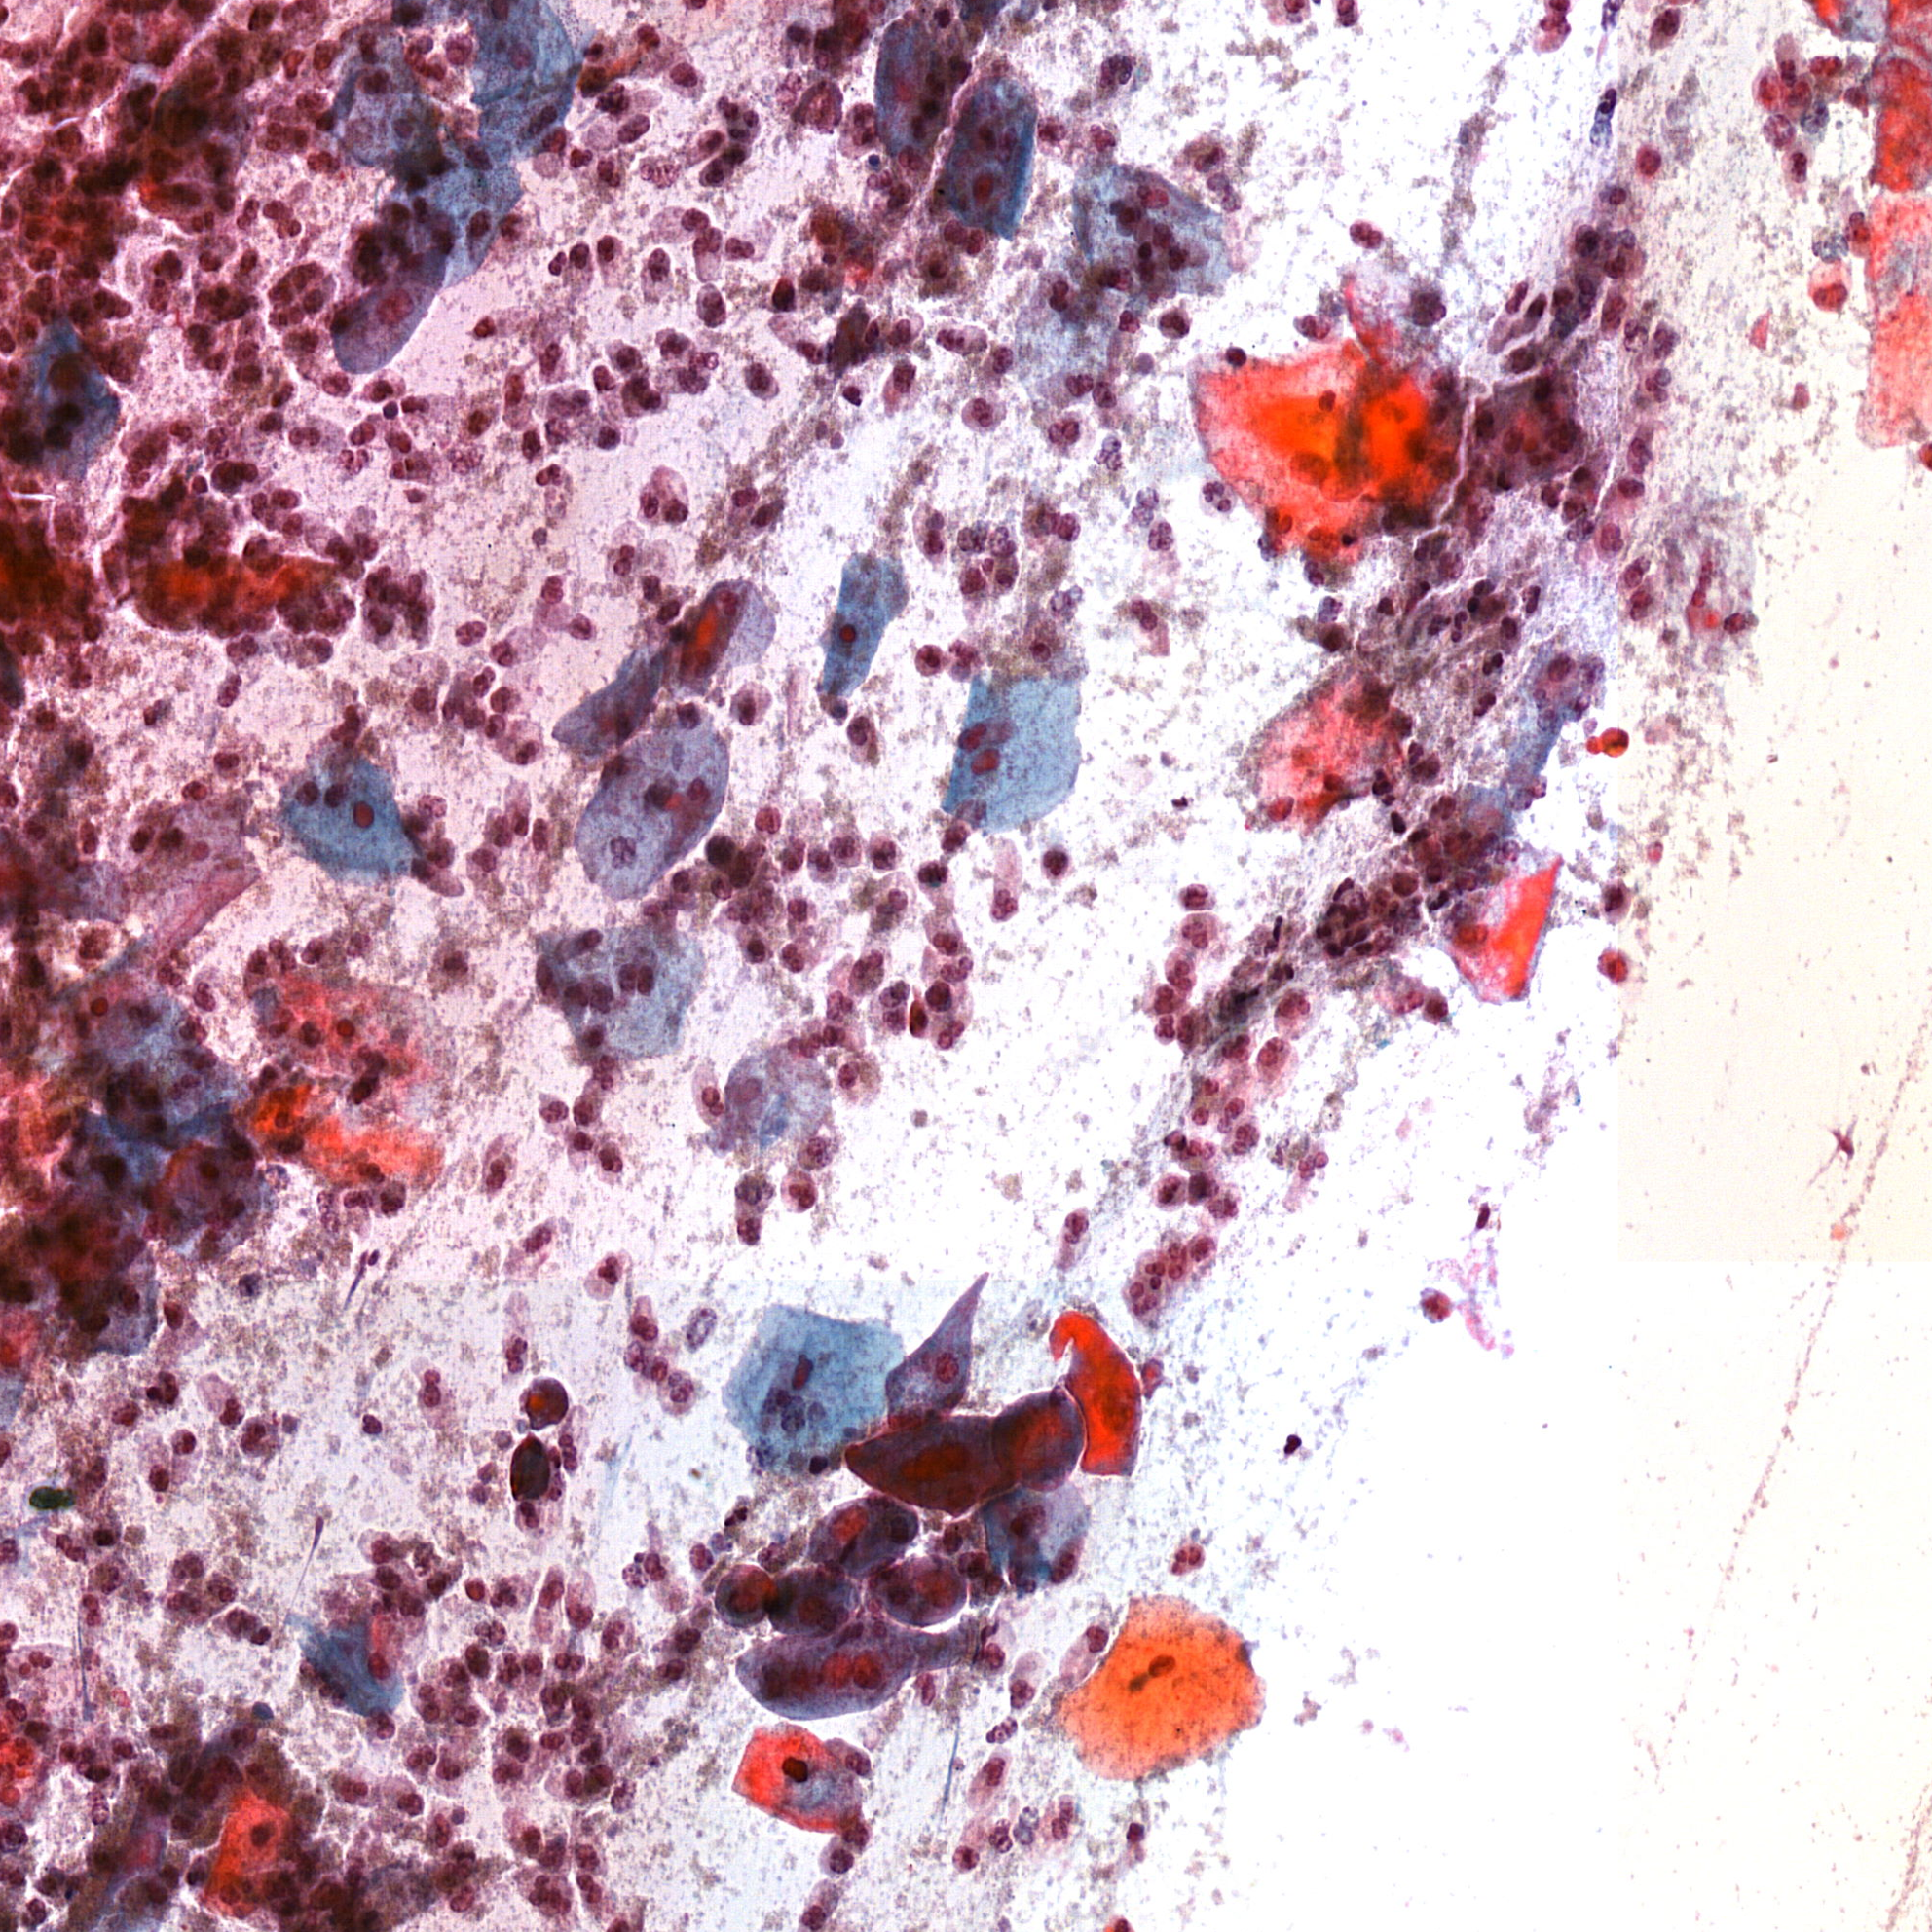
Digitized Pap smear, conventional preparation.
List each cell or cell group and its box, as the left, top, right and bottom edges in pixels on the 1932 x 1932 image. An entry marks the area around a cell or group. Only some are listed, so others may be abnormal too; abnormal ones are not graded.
Abnormal epithelial cells: left=953, top=1222, right=1246, bottom=1573
Negative for intraepithelial lesion or malignancy (NILM): left=846, top=573, right=1166, bottom=917; left=956, top=1525, right=1358, bottom=1876
Unsuitable for assessment: left=885, top=5, right=1119, bottom=236; left=1328, top=758, right=1663, bottom=1092; left=0, top=1604, right=137, bottom=1931